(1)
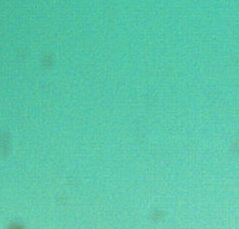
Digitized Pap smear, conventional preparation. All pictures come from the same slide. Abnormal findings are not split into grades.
Screening result: not suitable for evaluation
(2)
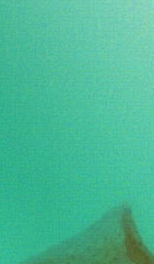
Screening result: not suitable for evaluation
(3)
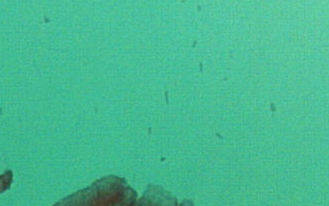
Screening result: not suitable for evaluation
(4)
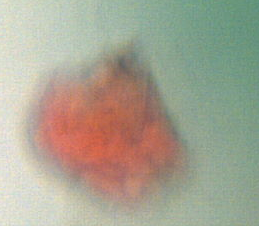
Screening result: not suitable for evaluation
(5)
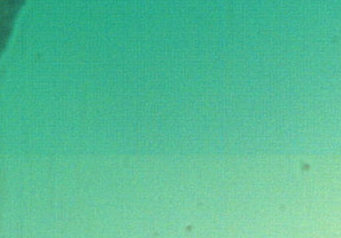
Screening result: not suitable for evaluation